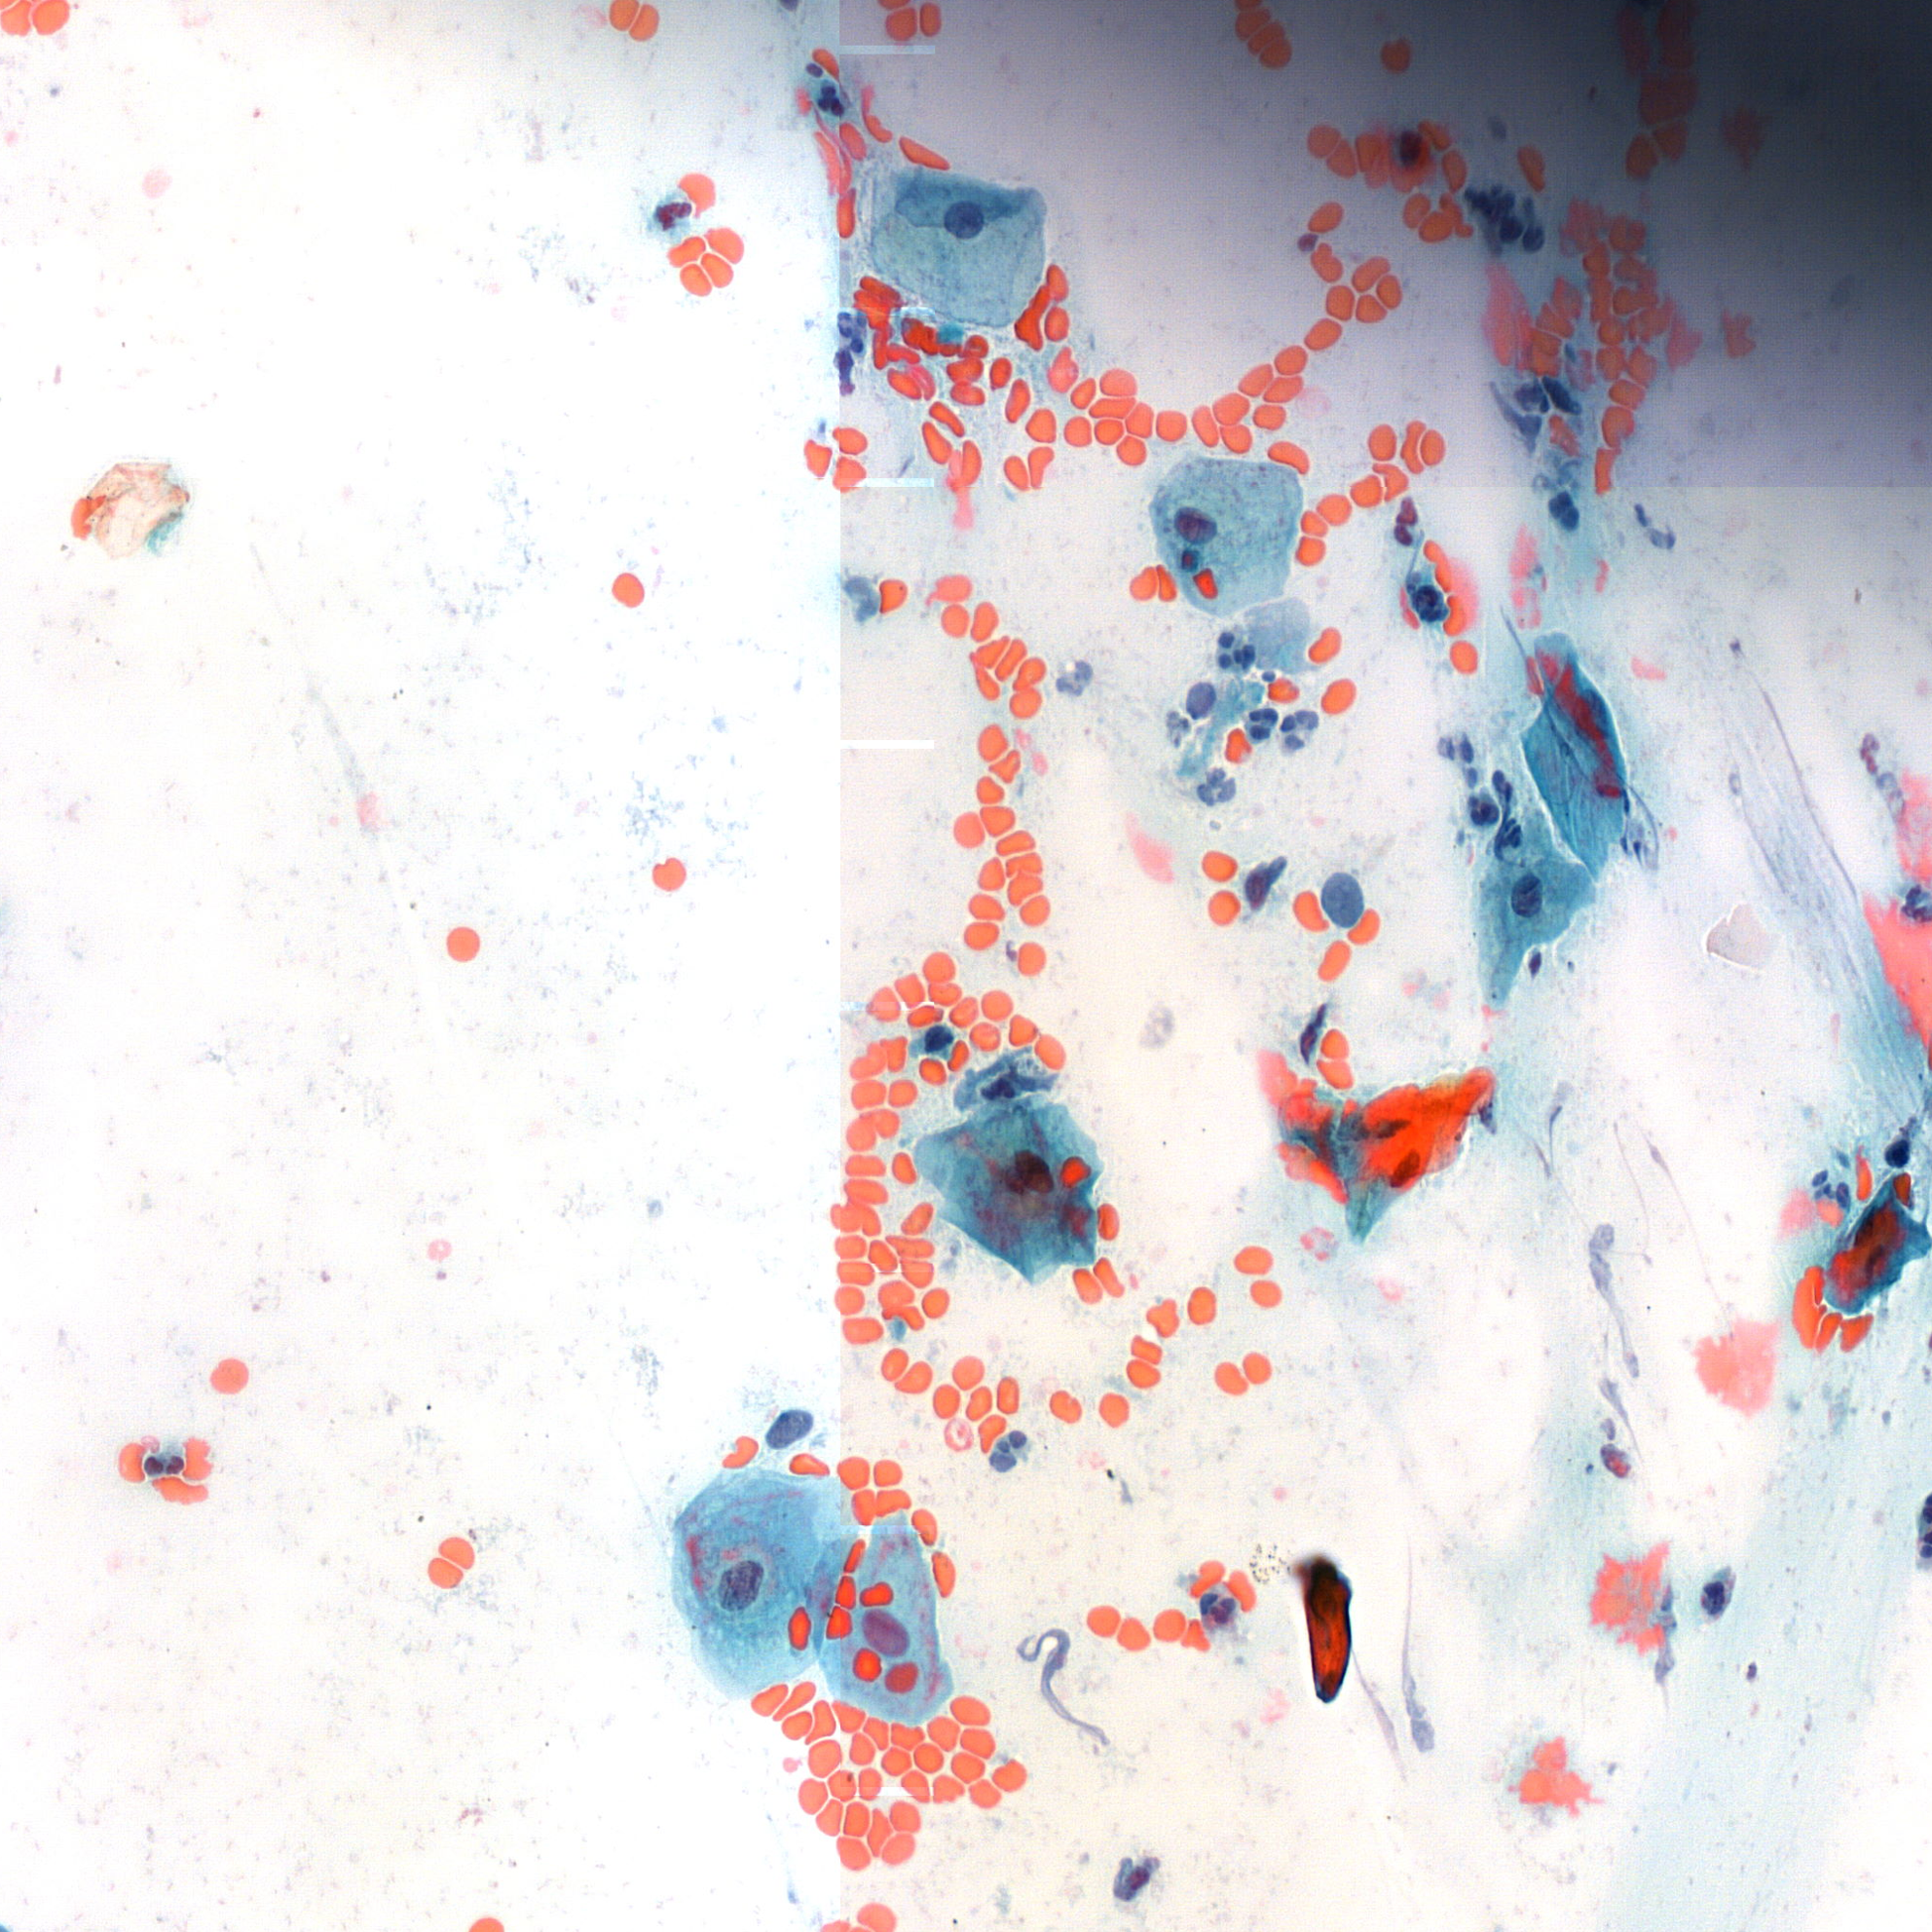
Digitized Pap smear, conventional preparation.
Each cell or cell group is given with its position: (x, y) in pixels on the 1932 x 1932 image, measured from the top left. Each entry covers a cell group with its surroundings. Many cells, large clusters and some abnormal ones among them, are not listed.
Negative for intraepithelial lesion or malignancy (NILM) at (947, 253)
Negative for intraepithelial lesion or malignancy (NILM) at (1224, 515)
Negative for intraepithelial lesion or malignancy (NILM) at (1545, 844)